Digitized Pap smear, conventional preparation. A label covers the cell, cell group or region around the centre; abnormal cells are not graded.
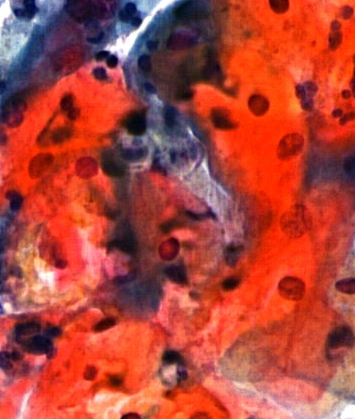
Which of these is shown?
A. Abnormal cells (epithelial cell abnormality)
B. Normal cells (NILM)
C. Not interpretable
C. Not interpretable